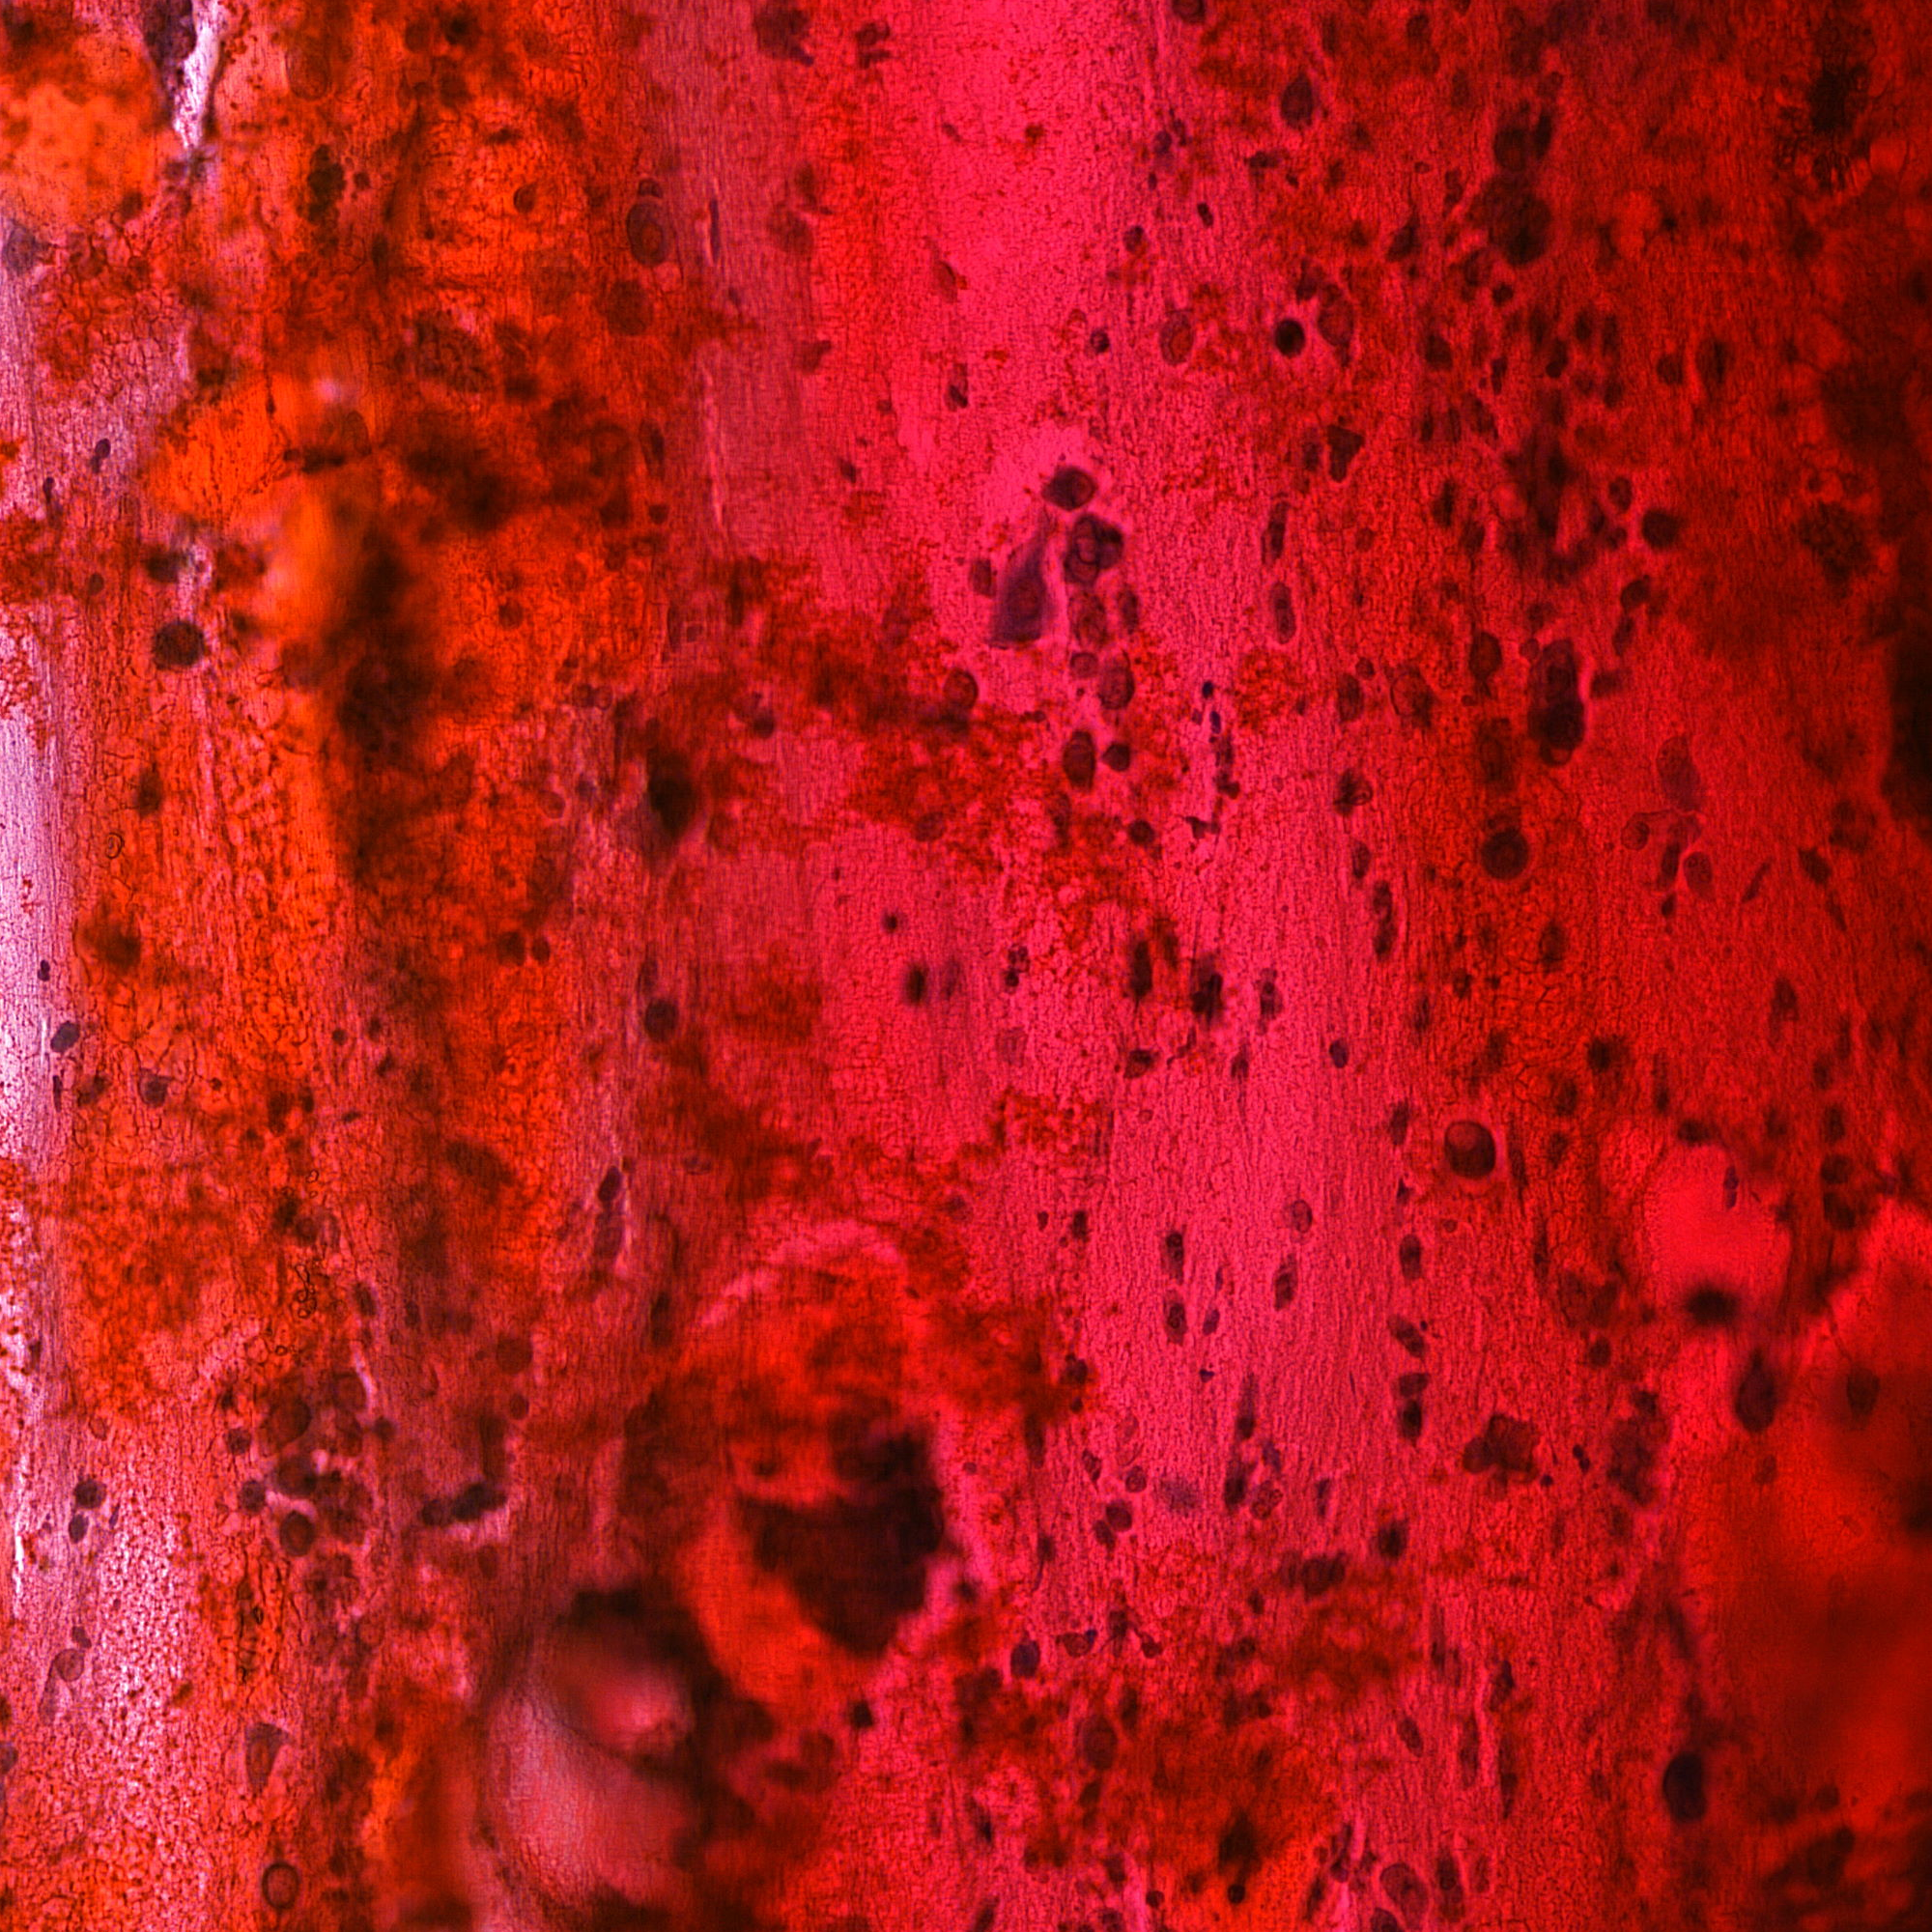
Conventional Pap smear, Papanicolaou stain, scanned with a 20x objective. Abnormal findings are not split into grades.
Seen here: unsuitable for assessment.